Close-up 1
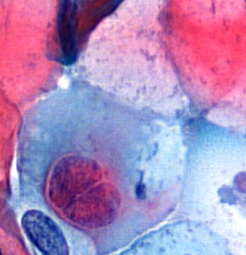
Papanicolaou-stained cervical smear.
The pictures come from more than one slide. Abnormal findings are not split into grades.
{"screening_result": "abnormal cells (epithelial cell abnormality)"}
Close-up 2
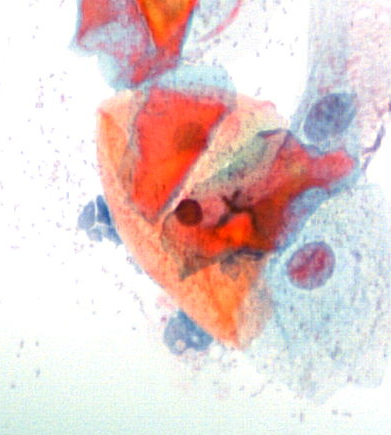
{"screening_result": "abnormal cells (epithelial cell abnormality)"}
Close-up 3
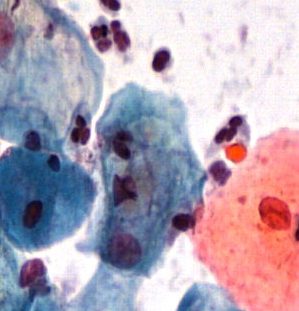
{"screening_result": "normal cells (NILM)"}
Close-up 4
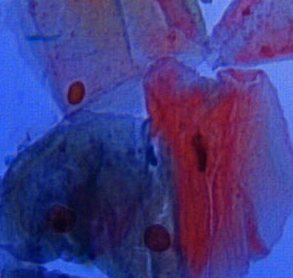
{"screening_result": "normal cells (NILM)"}
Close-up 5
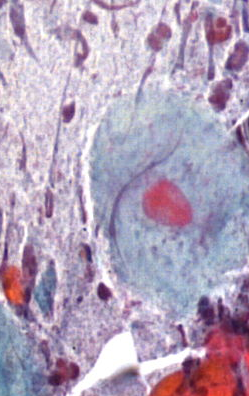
{"screening_result": "abnormal cells (epithelial cell abnormality)"}
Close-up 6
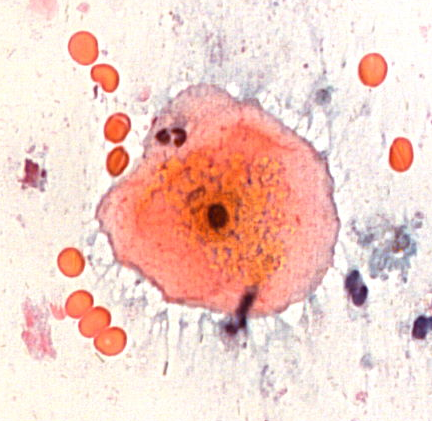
{"screening_result": "normal cells (NILM)"}
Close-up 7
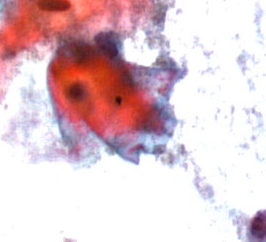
{"screening_result": "normal cells (NILM)"}
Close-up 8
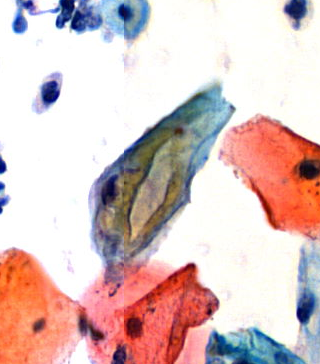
{"screening_result": "normal cells (NILM)"}